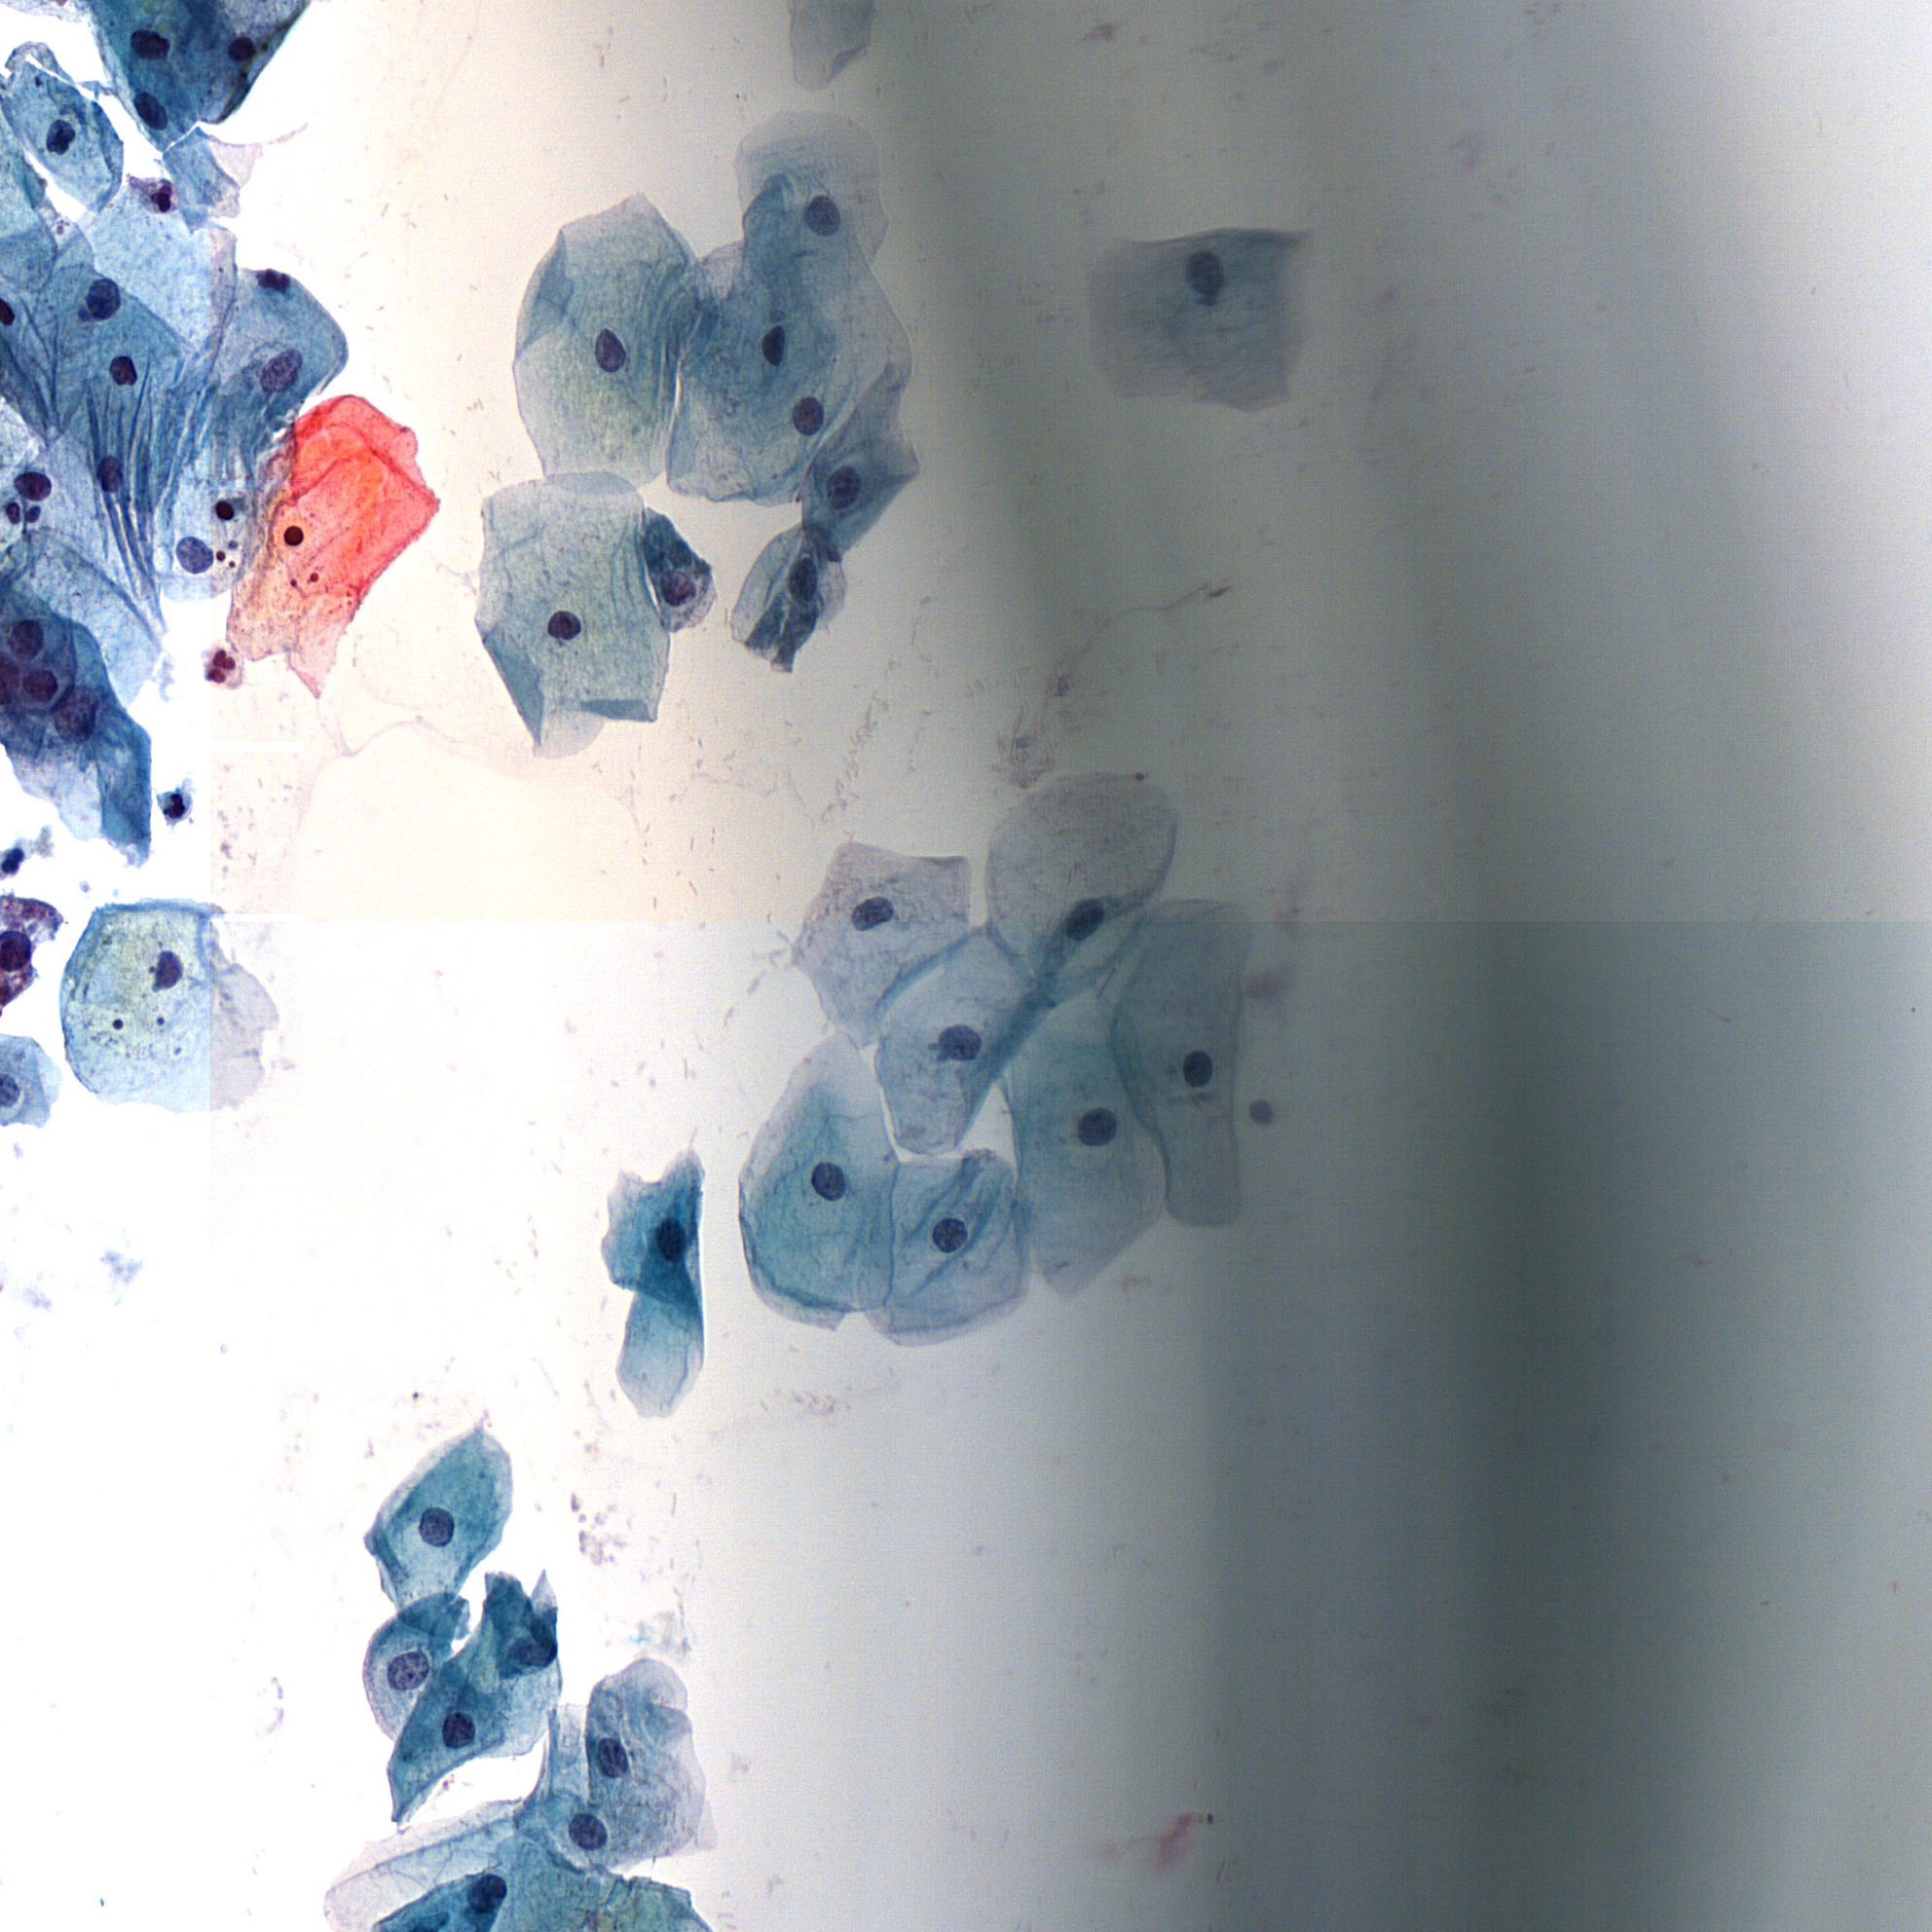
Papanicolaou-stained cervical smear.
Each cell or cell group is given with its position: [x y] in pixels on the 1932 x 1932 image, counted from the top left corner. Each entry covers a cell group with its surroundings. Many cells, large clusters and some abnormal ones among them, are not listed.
Abnormal epithelial cells: [190 56]; [85 724]
Negative for intraepithelial lesion or malignancy (NILM): [1211 281]; [565 653]; [927 1069]; [656 1292]